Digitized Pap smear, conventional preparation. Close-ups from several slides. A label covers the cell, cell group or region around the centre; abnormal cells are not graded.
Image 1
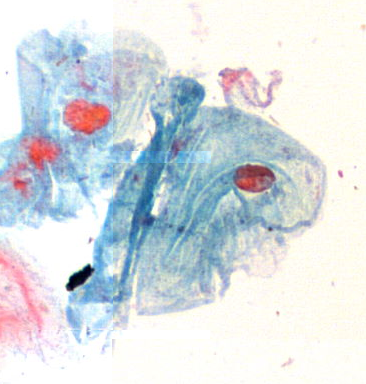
No epithelial abnormality (NILM).
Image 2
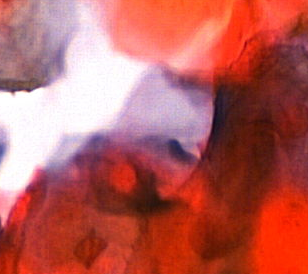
Unsuitable for assessment.
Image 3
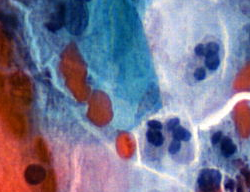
Classified as unsuitable for assessment.
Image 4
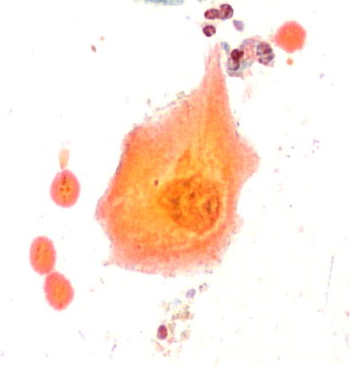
Read as epithelial cell abnormality.
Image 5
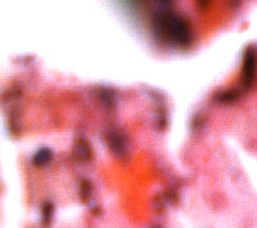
Unsuitable for assessment.